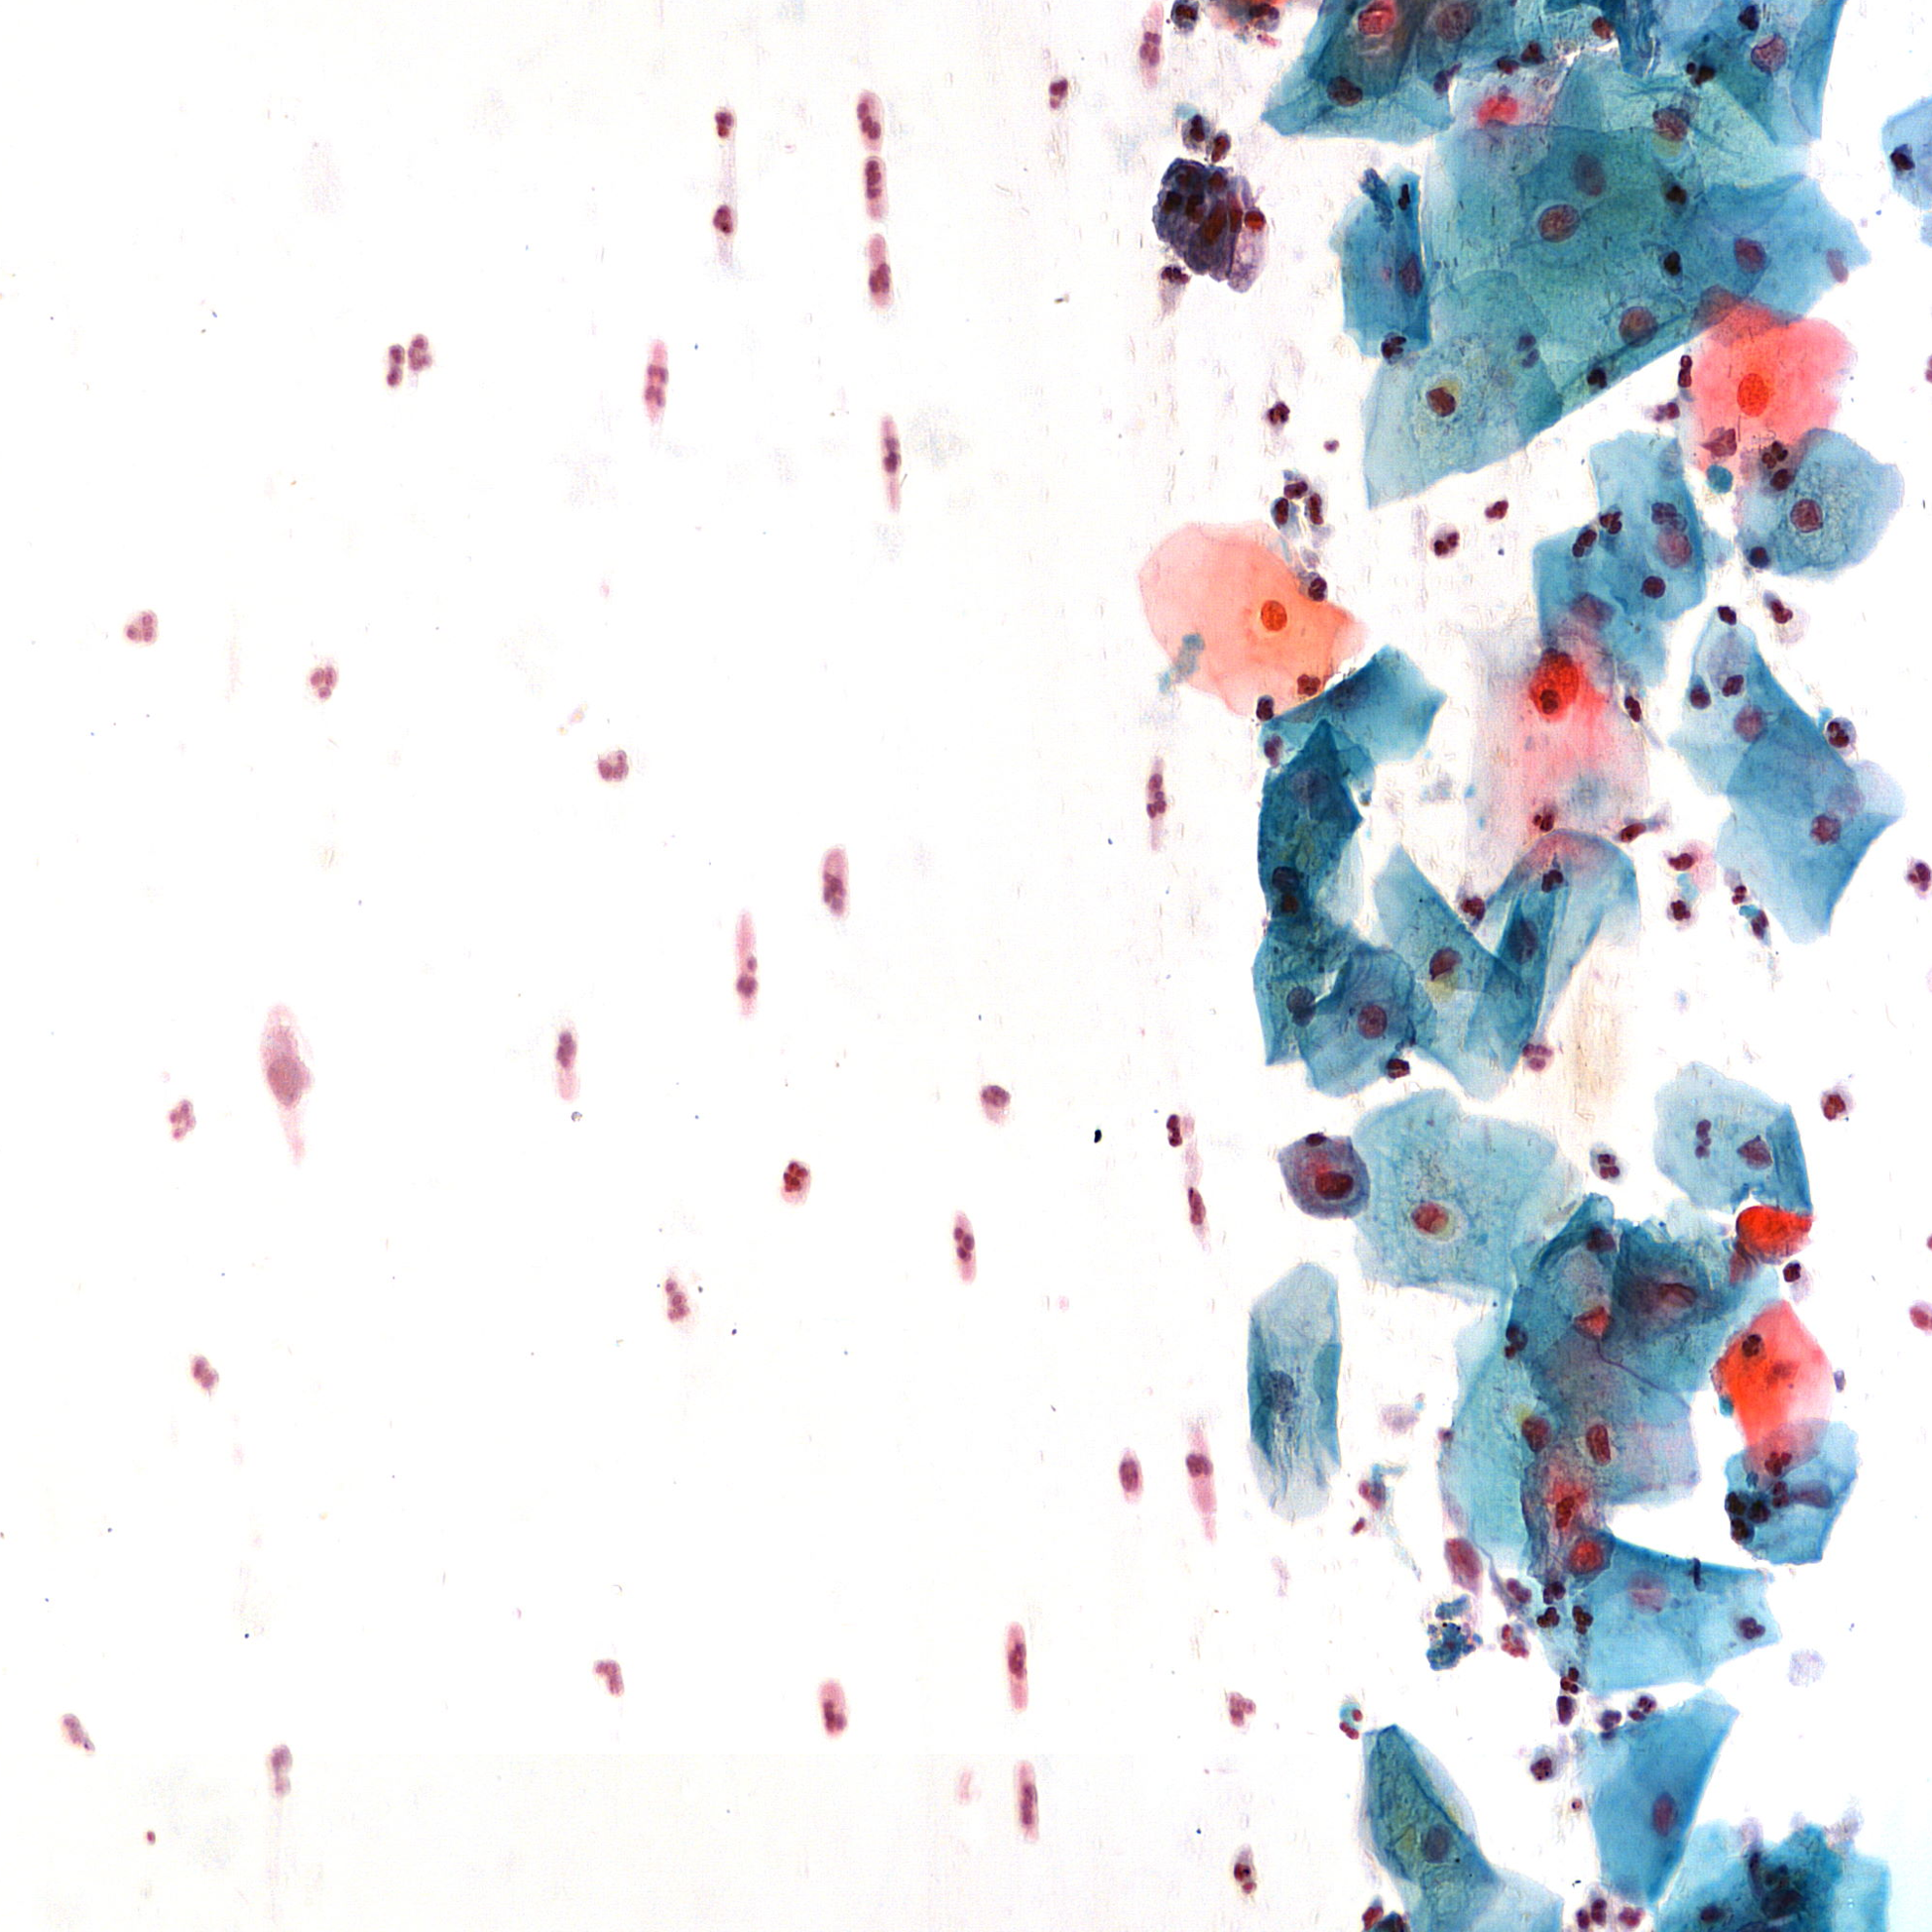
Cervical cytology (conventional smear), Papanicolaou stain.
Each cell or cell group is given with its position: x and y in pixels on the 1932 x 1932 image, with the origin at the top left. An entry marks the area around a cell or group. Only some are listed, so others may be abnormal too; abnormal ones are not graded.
1. Negative for intraepithelial lesion or malignancy (NILM): x=1370, y=67
2. Negative for intraepithelial lesion or malignancy (NILM): x=1767, y=442
3. Negative for intraepithelial lesion or malignancy (NILM): x=1727, y=1138
4. Negative for intraepithelial lesion or malignancy (NILM): x=1292, y=1375